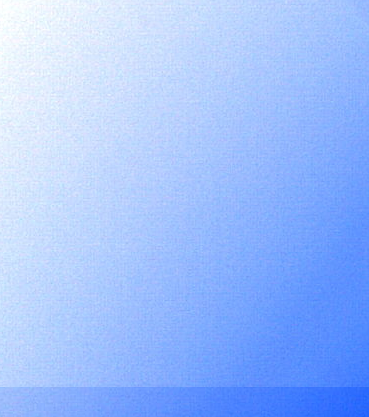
Papanicolaou-stained cervical smear.
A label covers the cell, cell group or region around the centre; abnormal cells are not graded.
Read as unsuitable for assessment.